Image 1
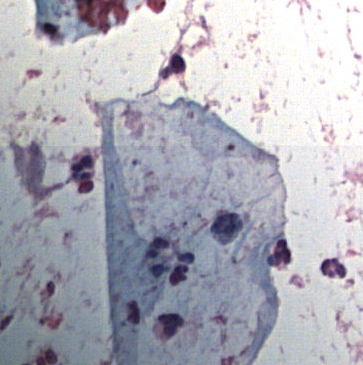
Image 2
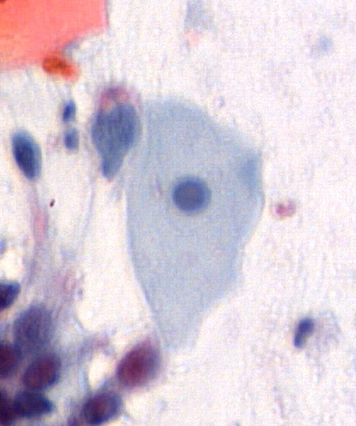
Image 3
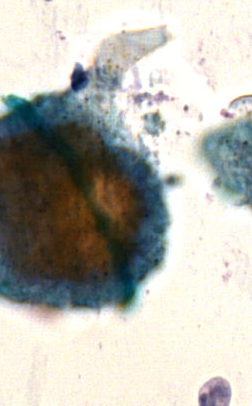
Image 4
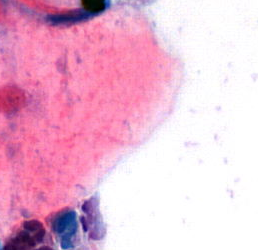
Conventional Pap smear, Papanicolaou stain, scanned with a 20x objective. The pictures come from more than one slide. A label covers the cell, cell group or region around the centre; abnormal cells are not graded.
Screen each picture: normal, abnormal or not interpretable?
Image 1: normal cells (NILM)
Image 2: unsuitable for assessment
Image 3: unsuitable for assessment
Image 4: normal cells (NILM)